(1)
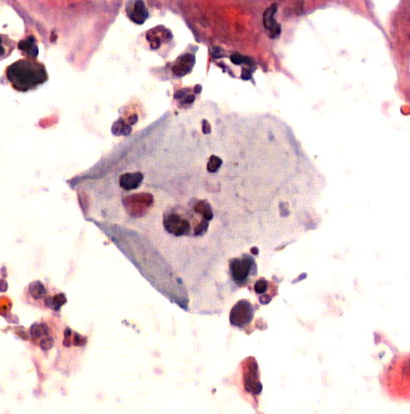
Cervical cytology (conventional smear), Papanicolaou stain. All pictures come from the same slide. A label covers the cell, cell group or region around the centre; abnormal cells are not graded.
Seen here: negative for intraepithelial lesion or malignancy (NILM).
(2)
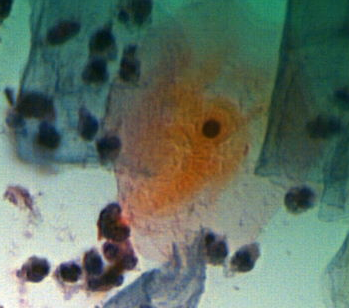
Interpretation: negative for intraepithelial lesion or malignancy (NILM).
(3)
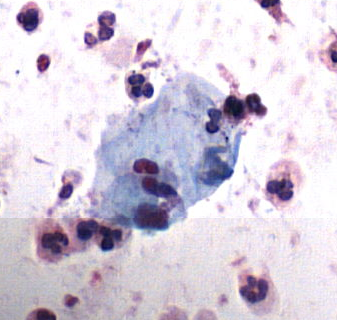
Read as negative for intraepithelial lesion or malignancy (NILM).
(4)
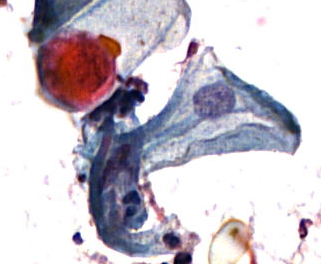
Read as abnormal cells (epithelial cell abnormality).